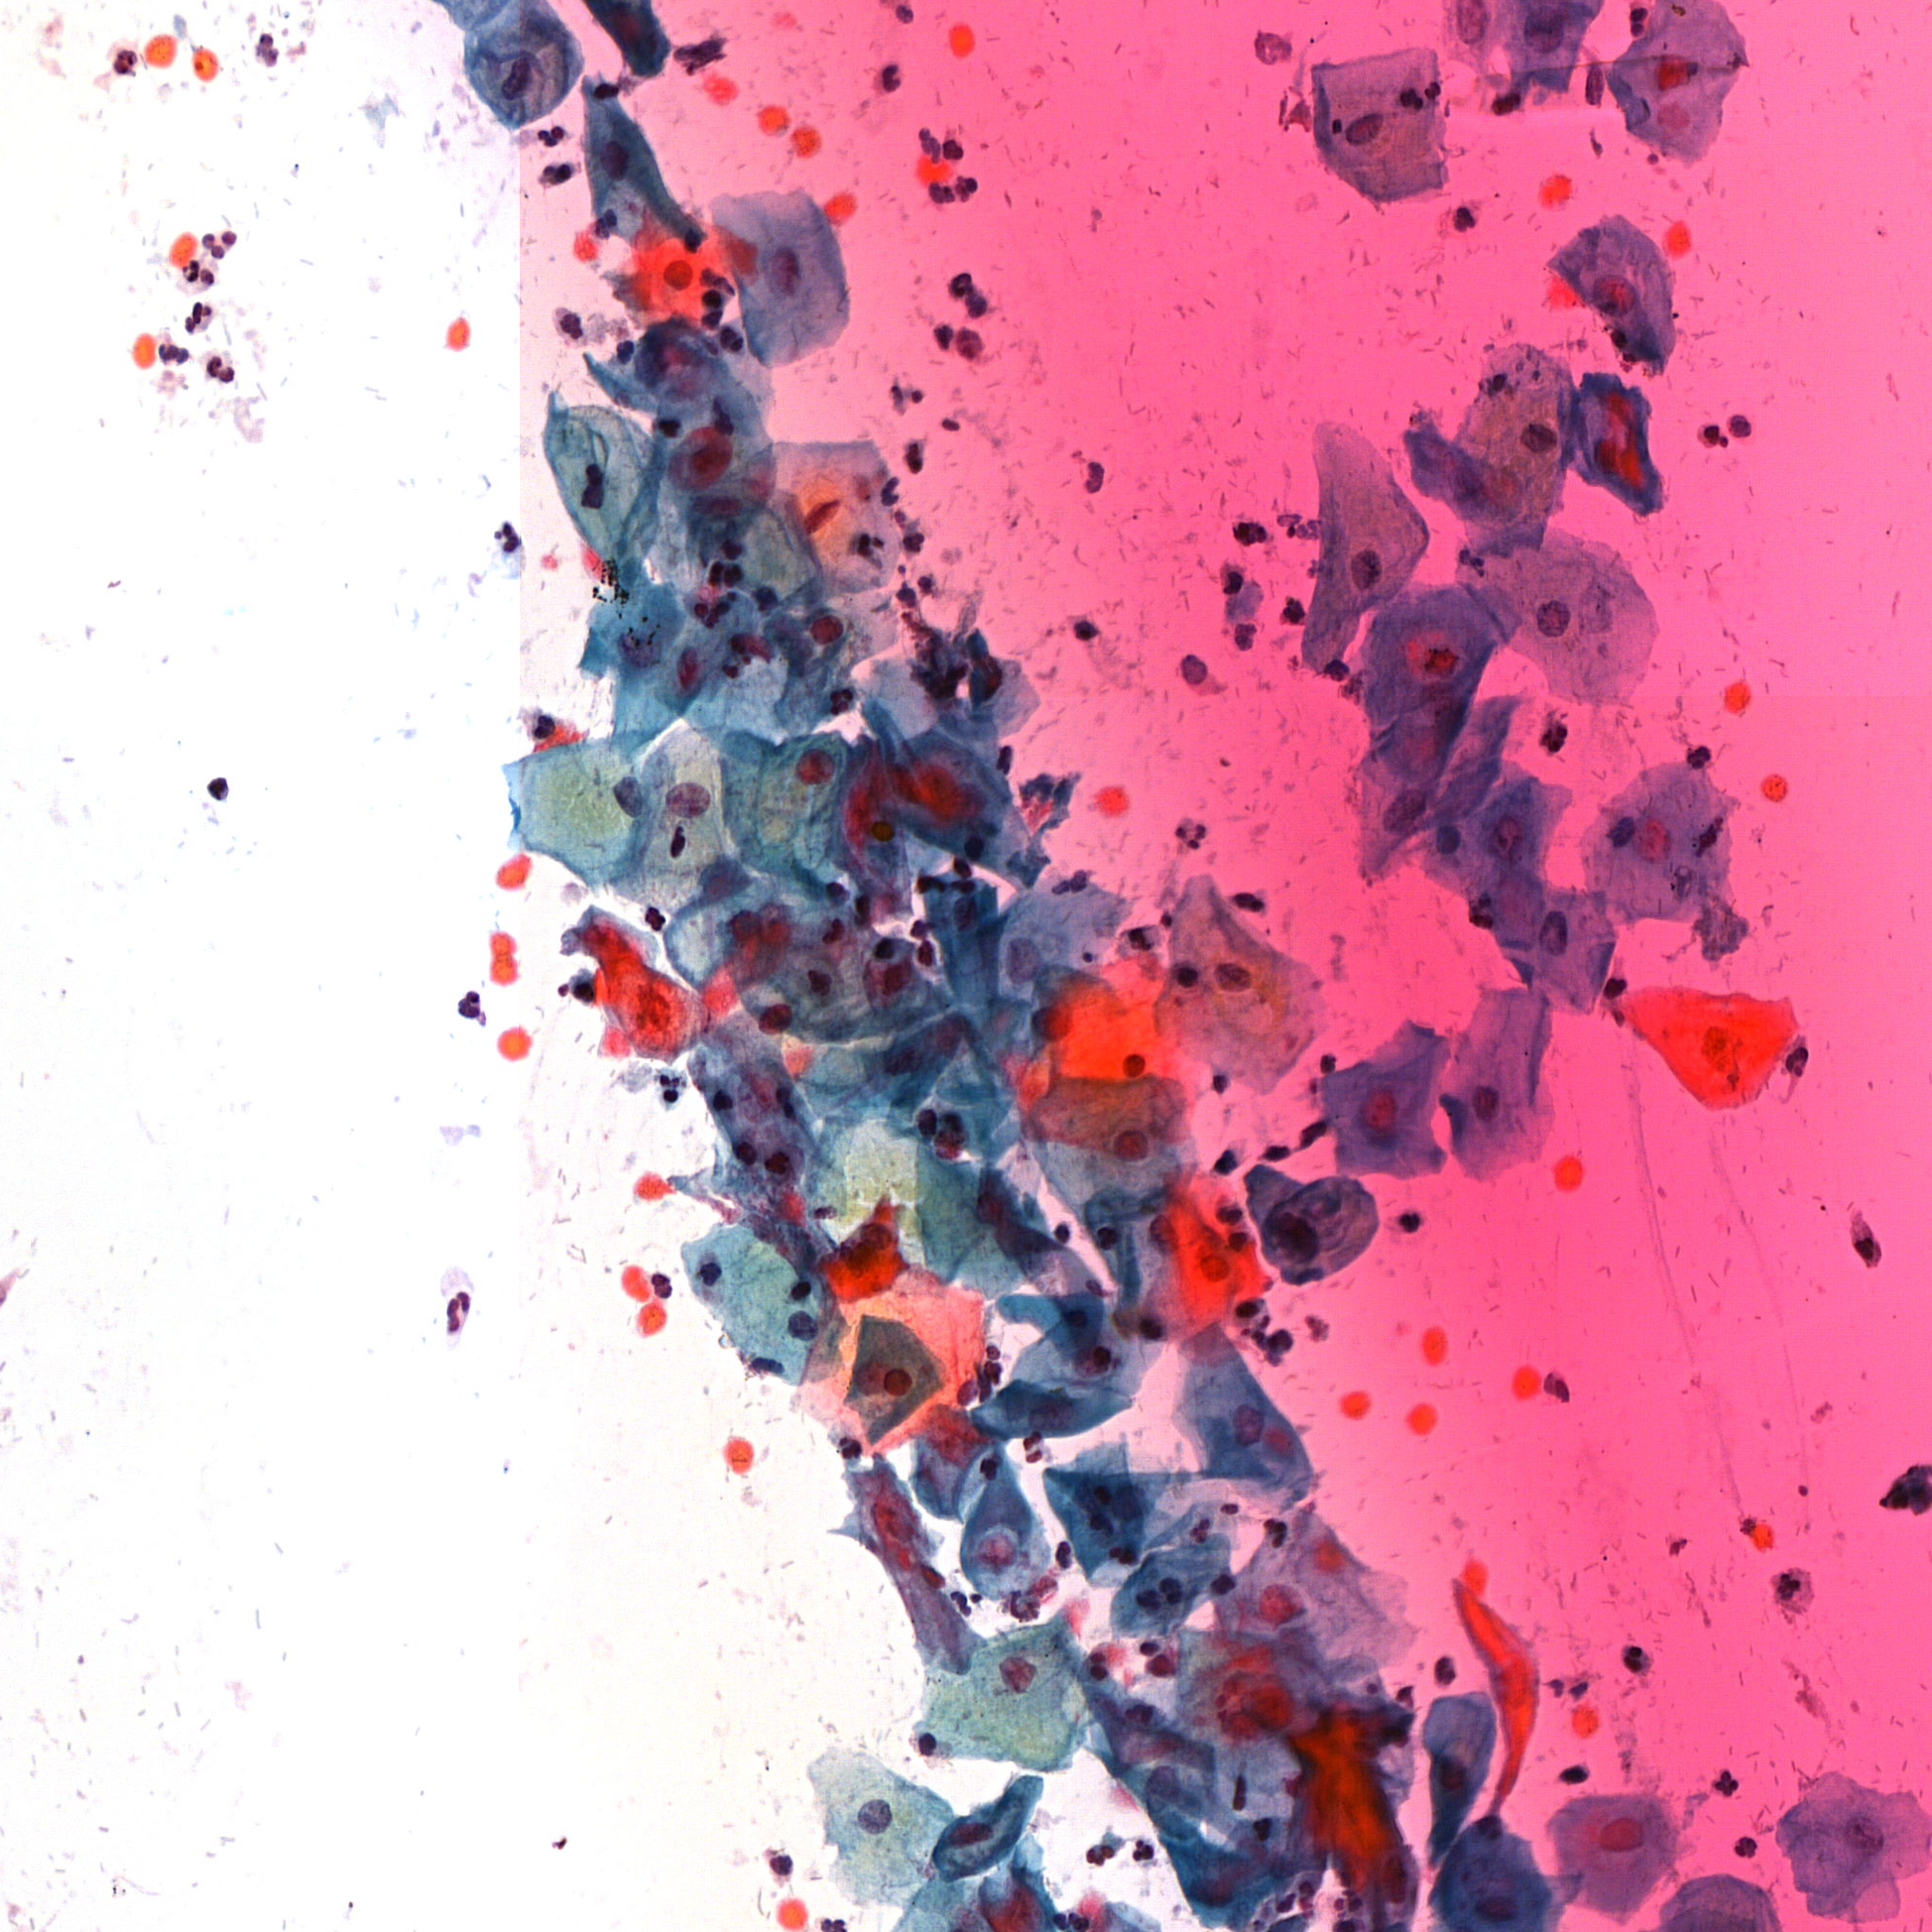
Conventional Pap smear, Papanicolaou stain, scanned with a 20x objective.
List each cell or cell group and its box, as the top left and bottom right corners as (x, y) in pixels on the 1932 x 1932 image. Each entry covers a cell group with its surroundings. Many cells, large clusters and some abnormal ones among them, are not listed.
- (1532, 825), (1791, 1055): not suitable for evaluation
- (926, 1006), (1250, 1289): negative for intraepithelial lesion or malignancy (NILM)
- (831, 1523), (1189, 1860): abnormal epithelial cells
- (728, 1671), (1134, 1932): negative for intraepithelial lesion or malignancy (NILM)